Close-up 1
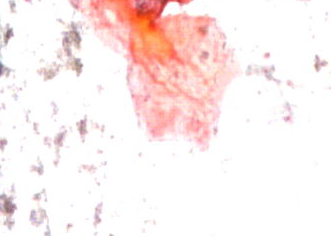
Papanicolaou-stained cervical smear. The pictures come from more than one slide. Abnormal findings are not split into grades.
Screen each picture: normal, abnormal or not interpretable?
Read as unsuitable for assessment.
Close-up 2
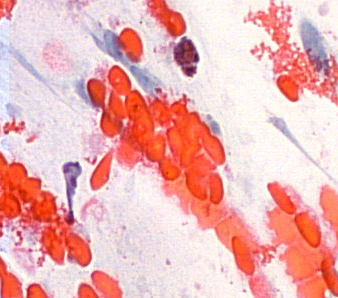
Interpretation: unsuitable for assessment.
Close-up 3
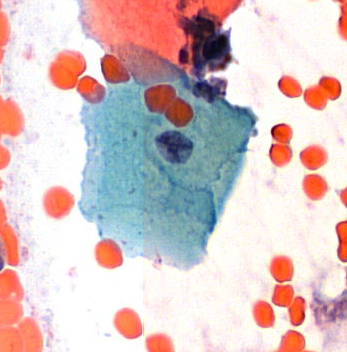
Classified as negative for intraepithelial lesion or malignancy (NILM).
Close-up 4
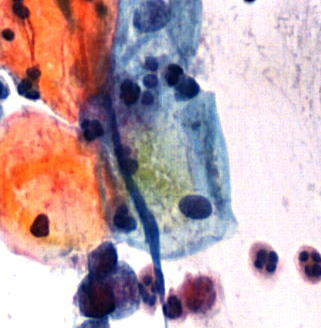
Classified as negative for intraepithelial lesion or malignancy (NILM).
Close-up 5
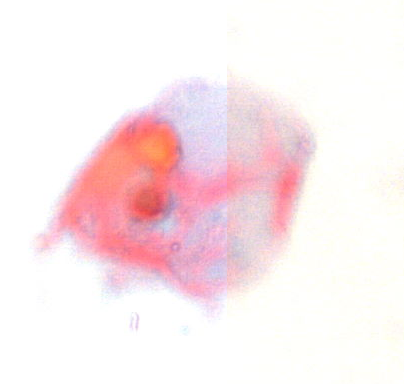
Seen here: unsuitable for assessment.